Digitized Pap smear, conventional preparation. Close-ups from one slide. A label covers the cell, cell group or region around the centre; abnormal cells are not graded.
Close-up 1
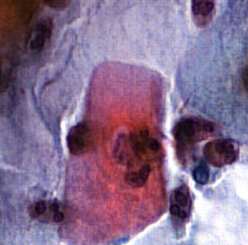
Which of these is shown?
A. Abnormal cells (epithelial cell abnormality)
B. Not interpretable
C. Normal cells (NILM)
C. Normal cells (NILM)
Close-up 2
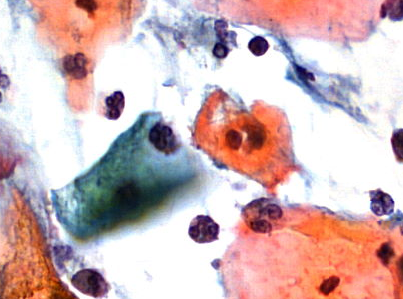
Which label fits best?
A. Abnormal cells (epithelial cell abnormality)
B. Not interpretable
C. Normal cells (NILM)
C. Normal cells (NILM)